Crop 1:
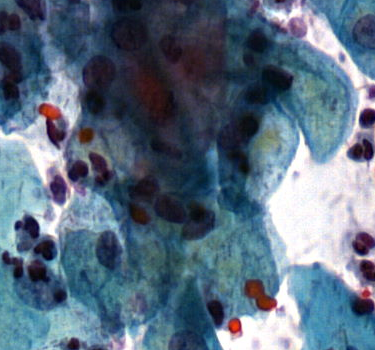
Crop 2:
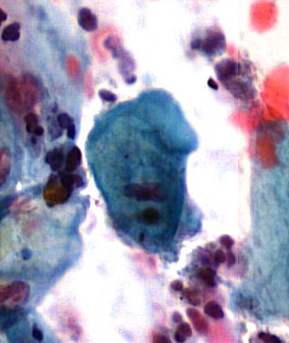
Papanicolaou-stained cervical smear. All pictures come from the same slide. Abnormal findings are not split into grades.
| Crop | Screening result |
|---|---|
| 1 | no epithelial abnormality (NILM) |
| 2 | no epithelial abnormality (NILM) |